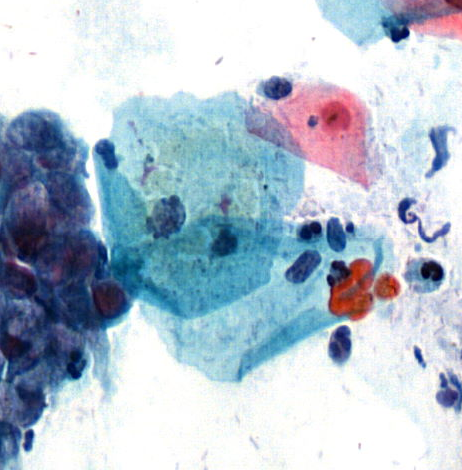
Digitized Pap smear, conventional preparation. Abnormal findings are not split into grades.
{"screening_result": "normal cells (NILM)"}